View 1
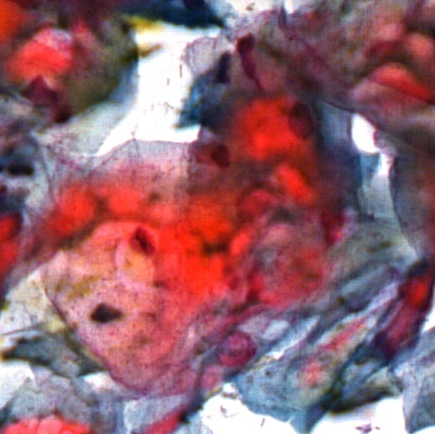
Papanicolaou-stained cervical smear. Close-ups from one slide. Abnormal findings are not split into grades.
Seen here: not suitable for evaluation.
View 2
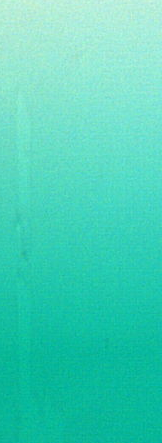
Classified as not suitable for evaluation.
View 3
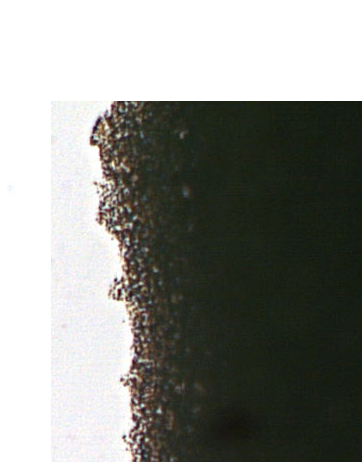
Read as not suitable for evaluation.
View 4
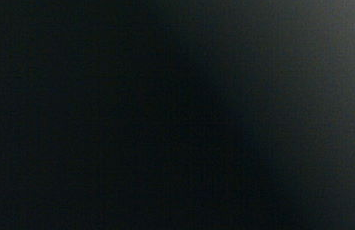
Classified as not suitable for evaluation.
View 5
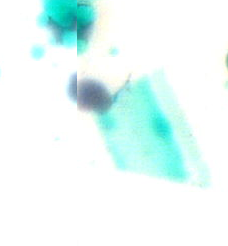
Classified as not suitable for evaluation.
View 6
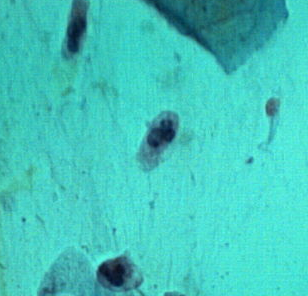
Read as not suitable for evaluation.